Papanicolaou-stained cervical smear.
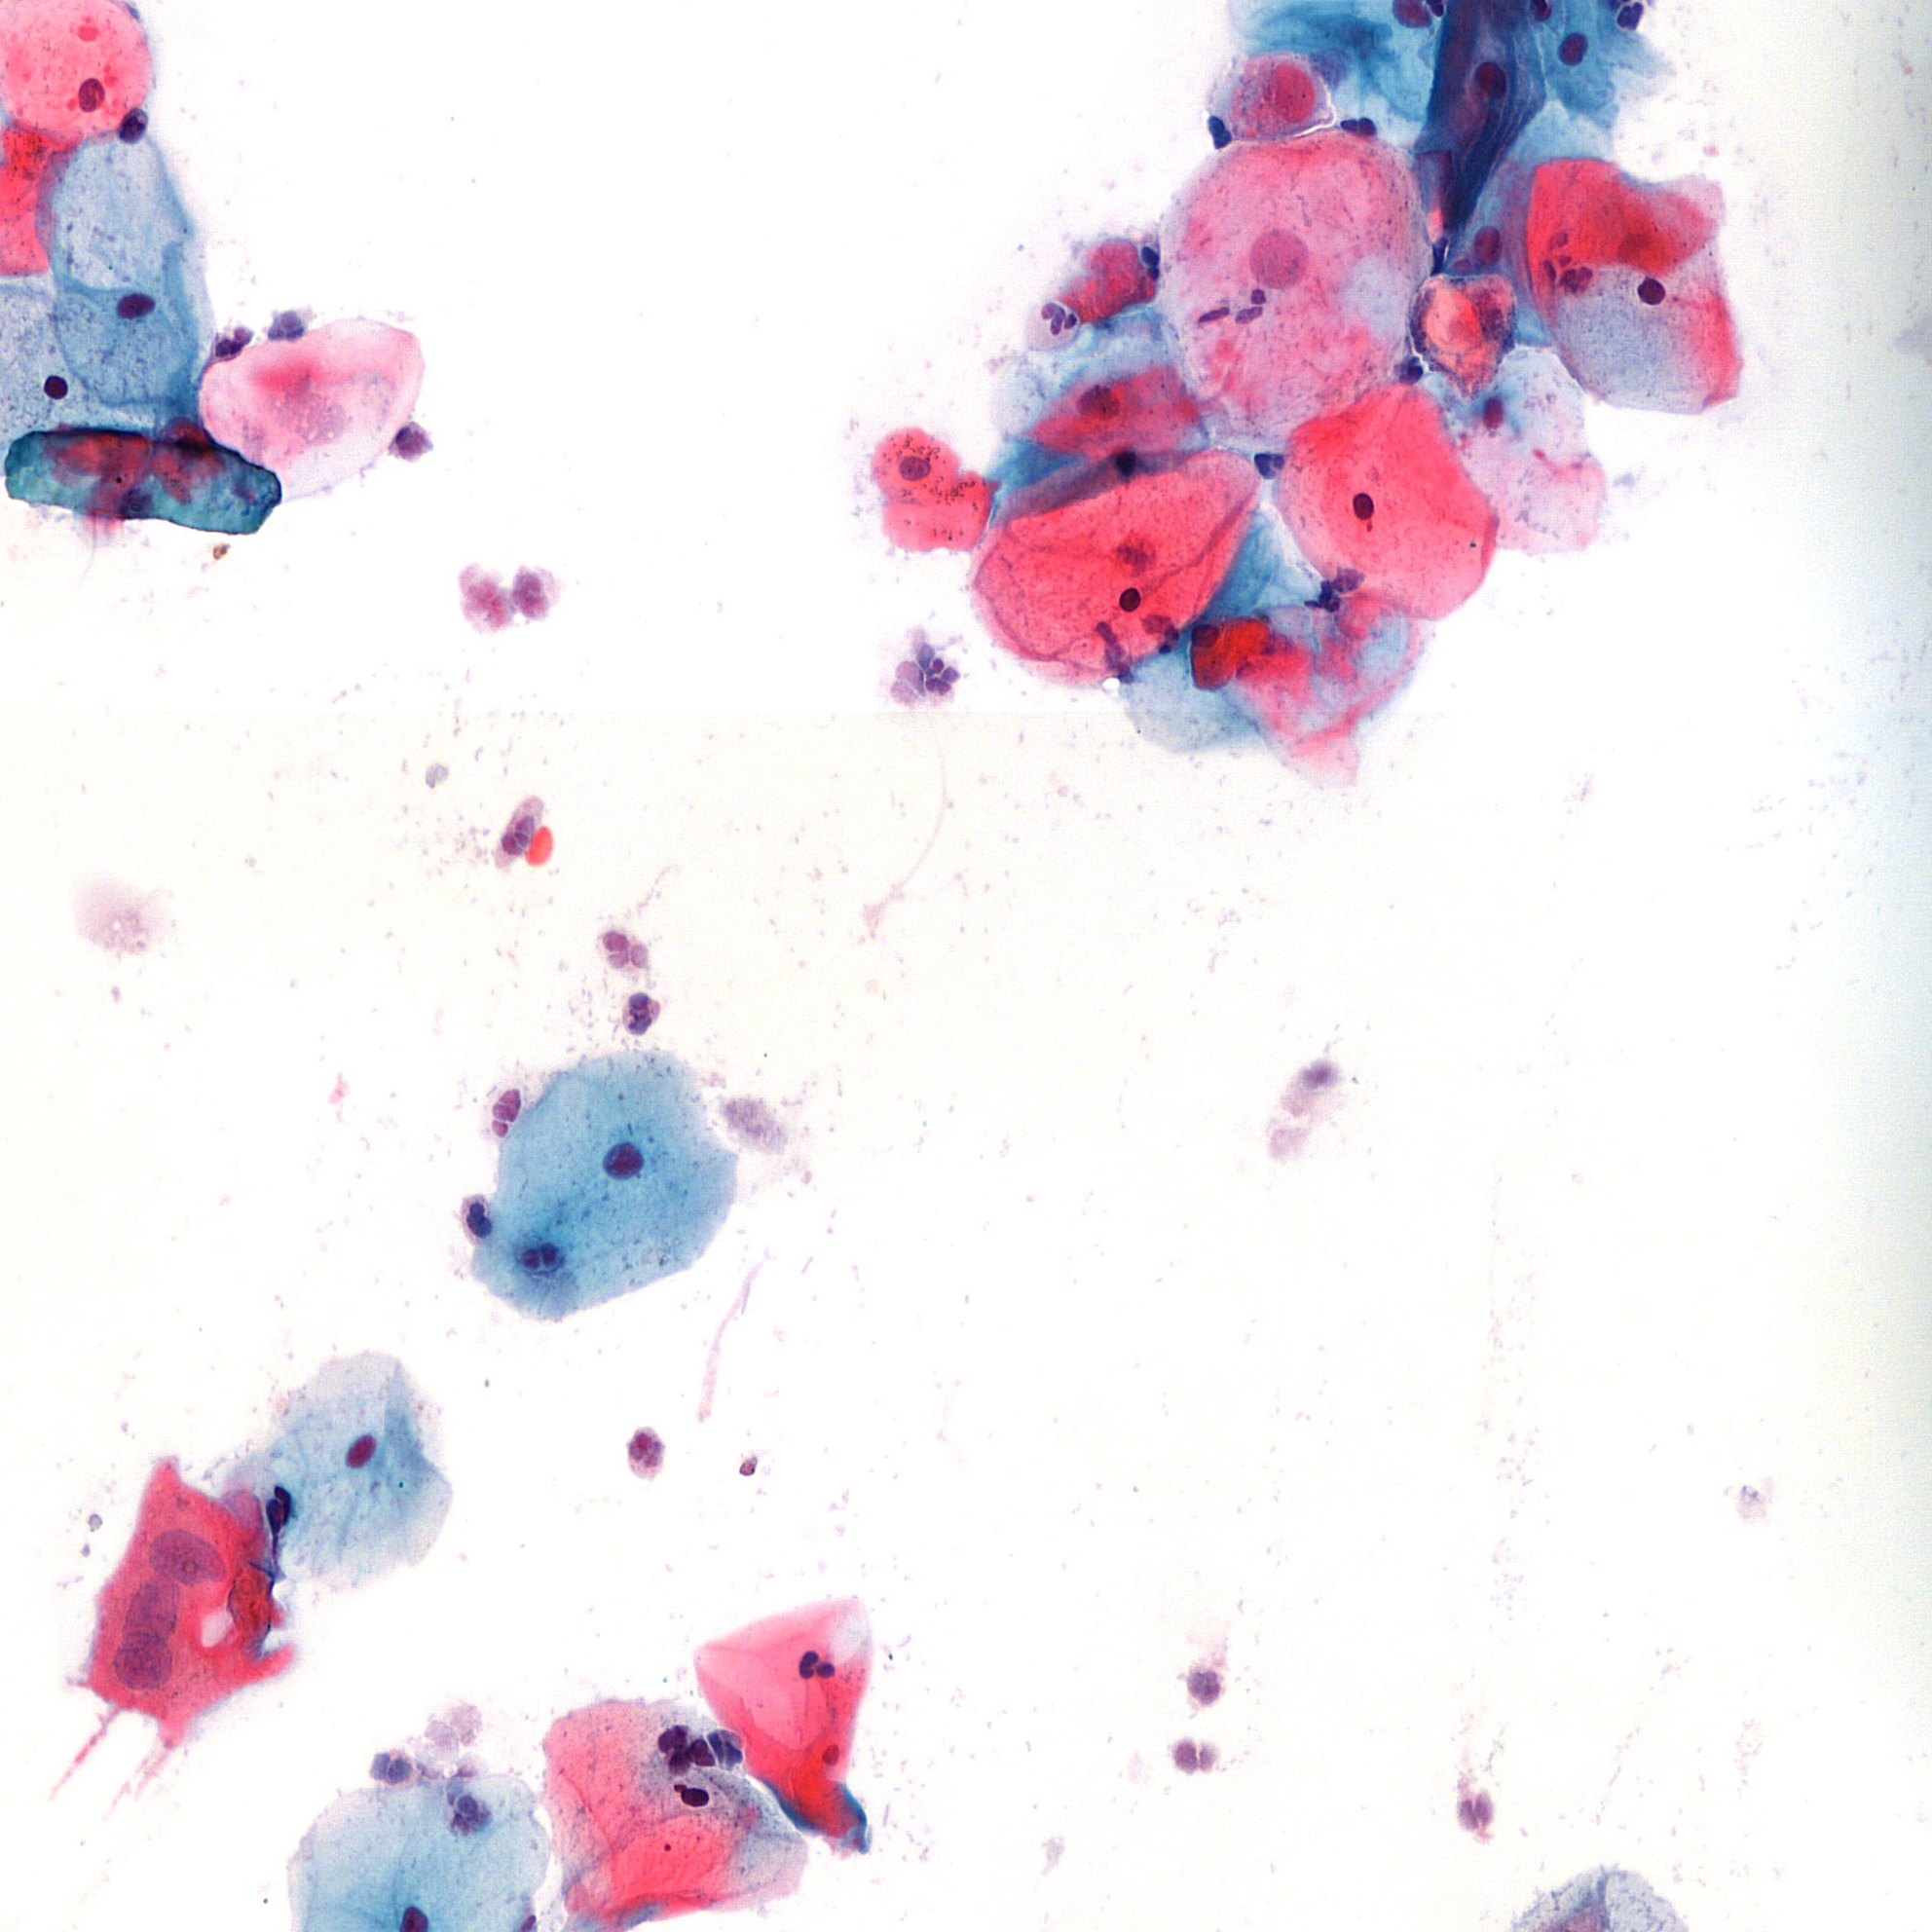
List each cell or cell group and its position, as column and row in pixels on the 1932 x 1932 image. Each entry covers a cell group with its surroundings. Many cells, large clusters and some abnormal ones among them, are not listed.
1. Normal cells (NILM): column 1579, row 49
2. Normal cells (NILM): column 83, row 184
3. Normal cells (NILM): column 1424, row 473
4. Normal cells (NILM): column 599, row 1182
5. Normal cells (NILM): column 785, row 1710
6. Normal cells (NILM): column 651, row 1766